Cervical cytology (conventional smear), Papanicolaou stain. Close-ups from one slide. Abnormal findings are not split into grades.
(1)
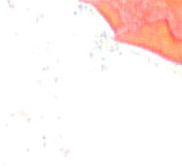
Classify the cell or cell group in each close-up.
Not suitable for evaluation.
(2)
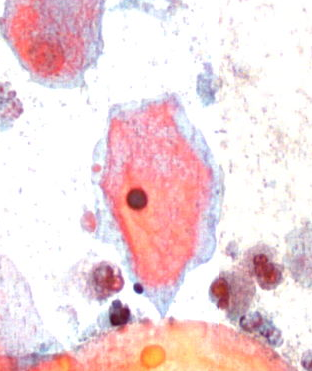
Classified as normal cells (NILM).
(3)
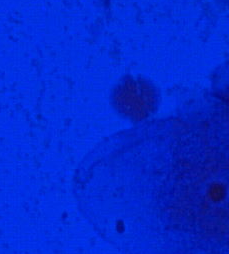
Not suitable for evaluation.
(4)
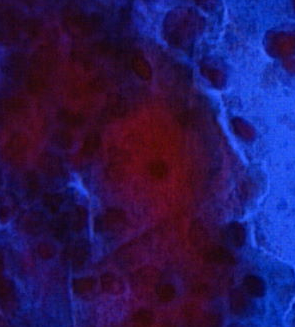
Not suitable for evaluation.
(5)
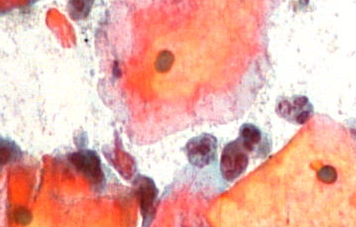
Classified as normal cells (NILM).
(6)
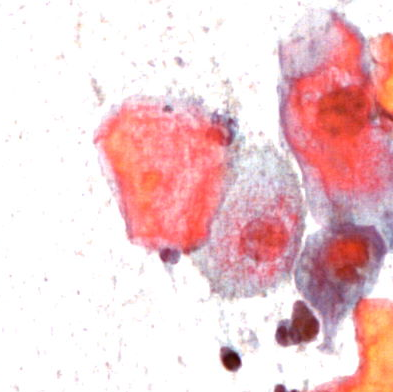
Interpretation: epithelial cell abnormality.